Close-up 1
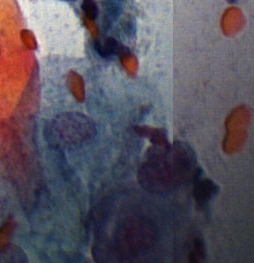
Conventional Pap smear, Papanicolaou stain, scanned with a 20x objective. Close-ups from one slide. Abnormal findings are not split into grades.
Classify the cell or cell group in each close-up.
Interpretation: no epithelial abnormality (NILM).
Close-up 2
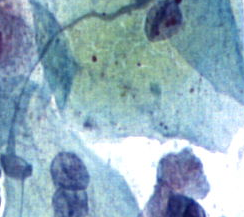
Seen here: epithelial cell abnormality.
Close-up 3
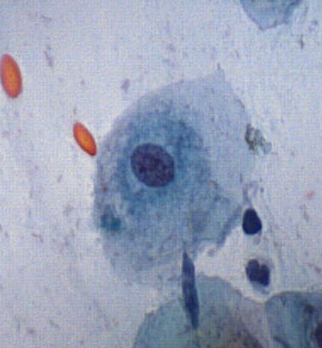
No epithelial abnormality (NILM).